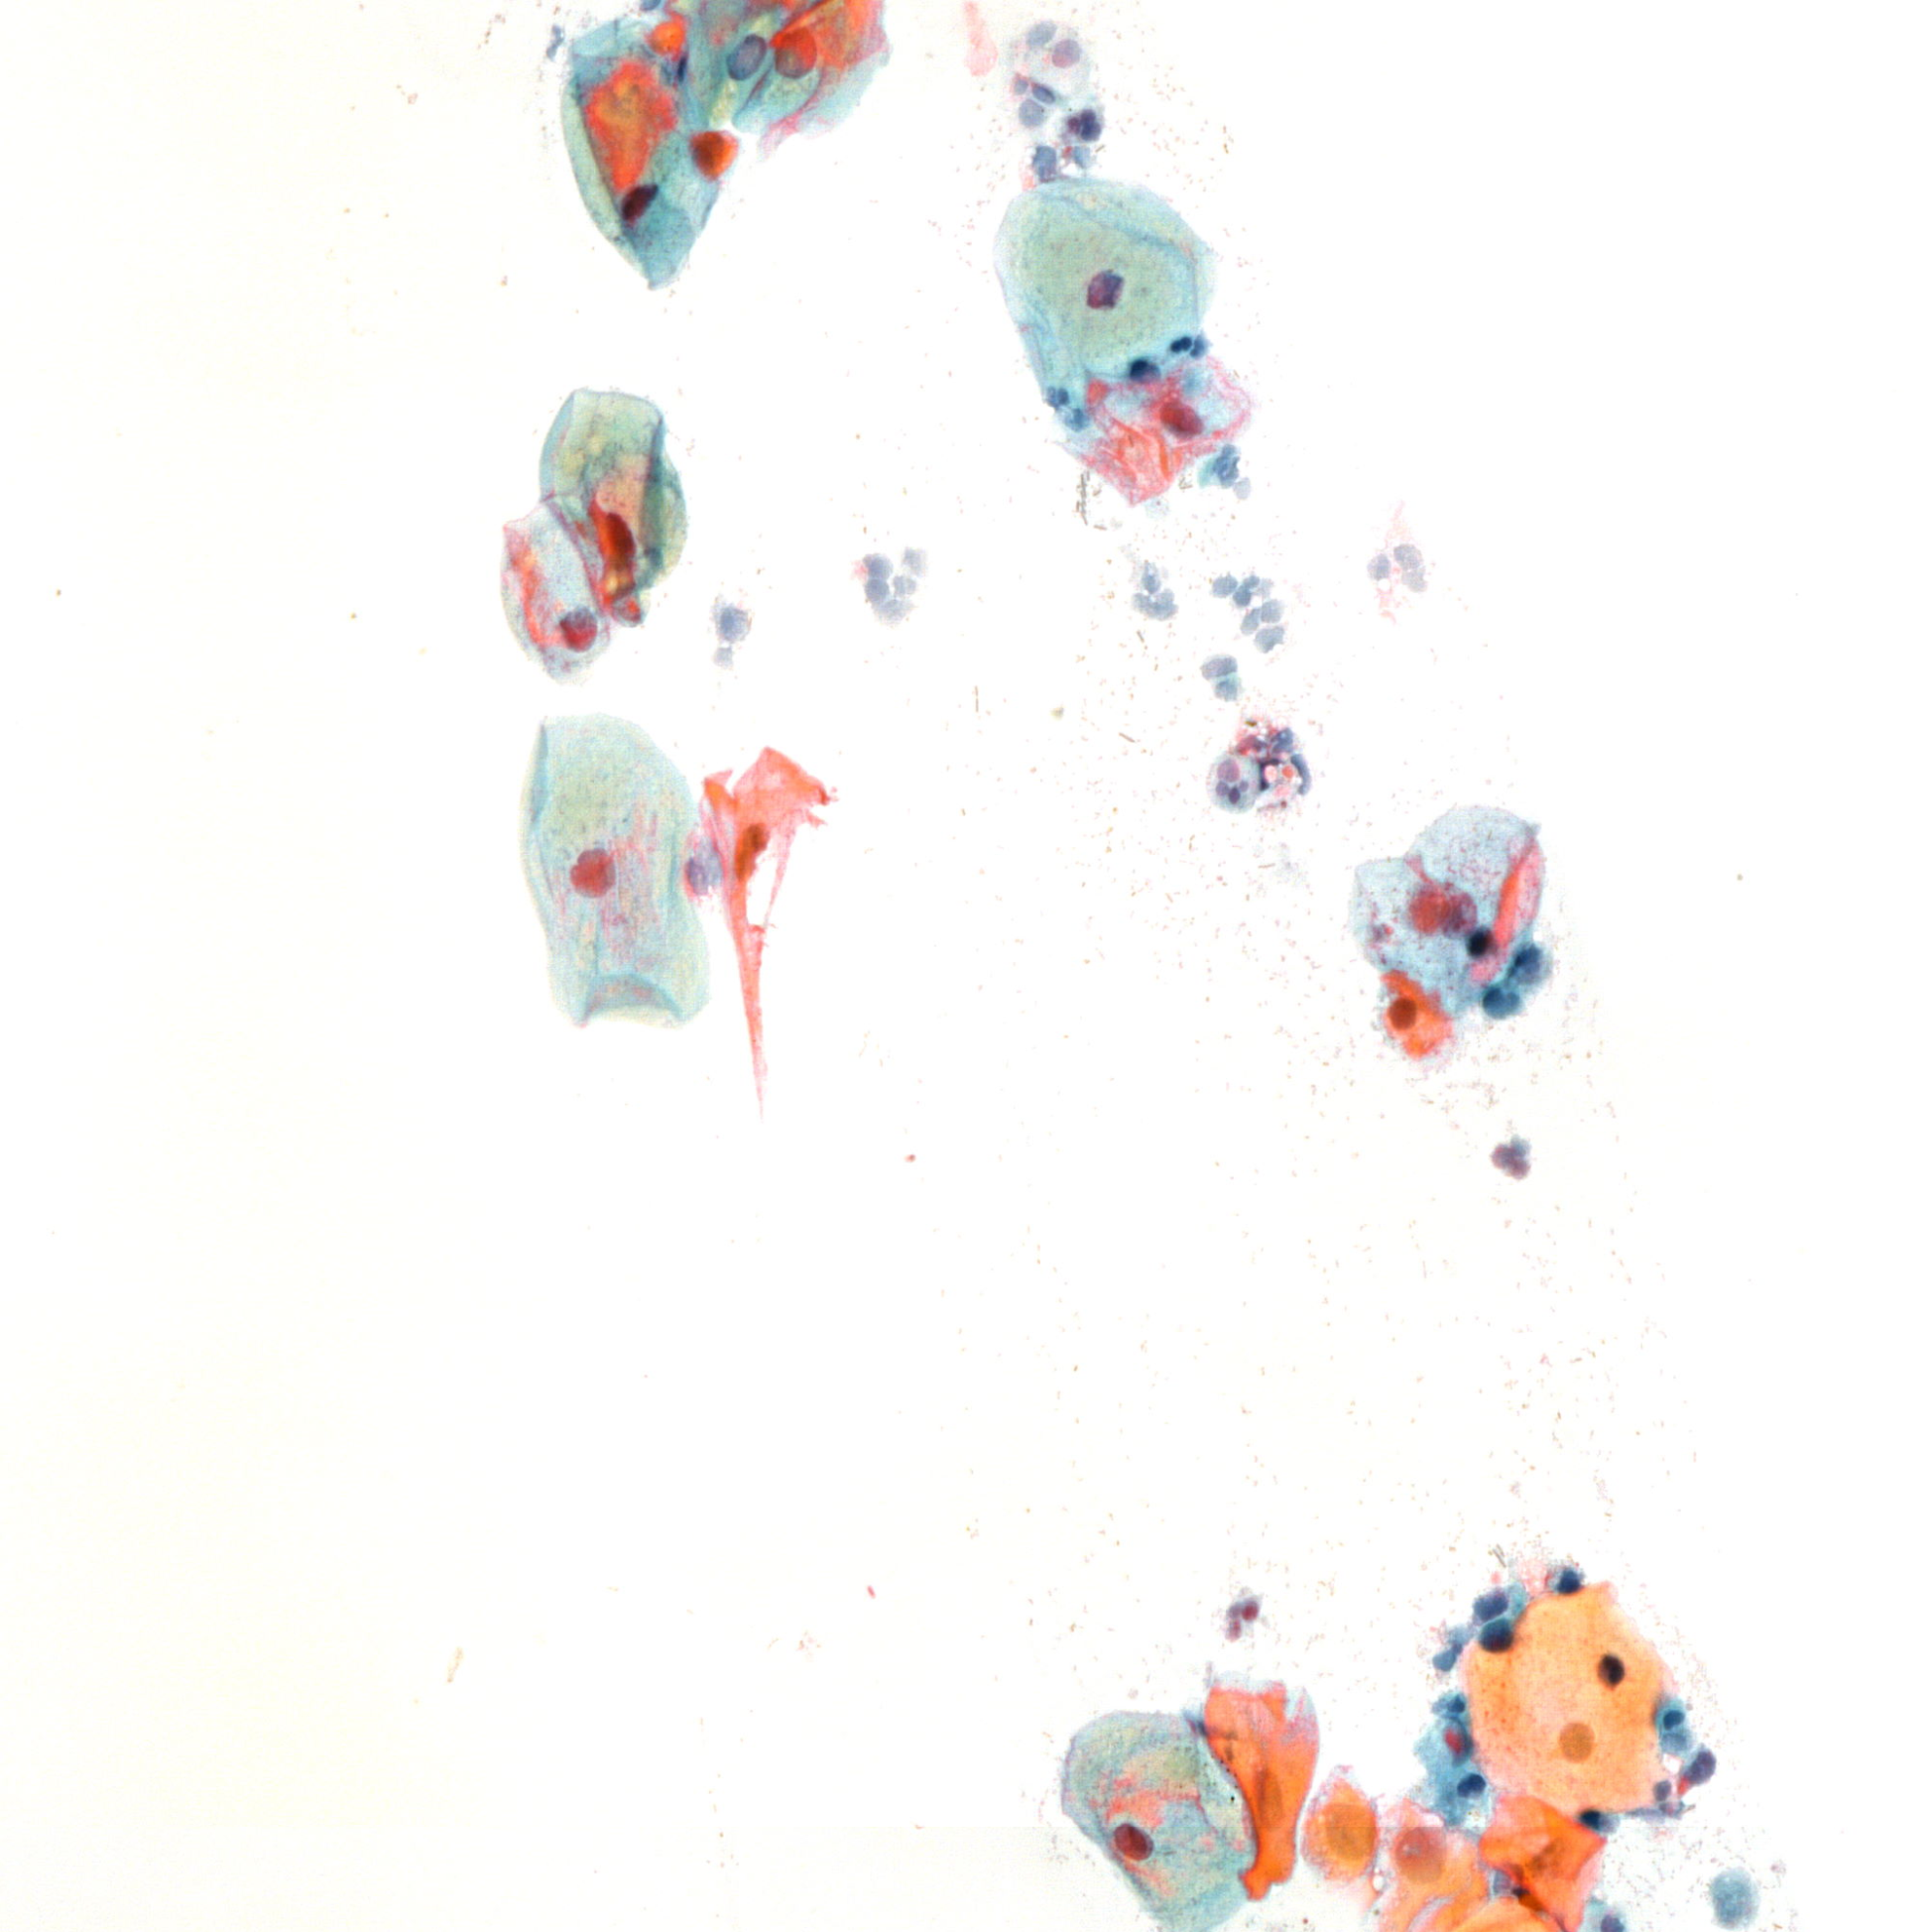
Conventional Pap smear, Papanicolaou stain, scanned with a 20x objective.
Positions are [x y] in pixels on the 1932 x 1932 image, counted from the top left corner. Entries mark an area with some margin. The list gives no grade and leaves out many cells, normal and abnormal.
- [829 24]: epithelial cell abnormality
- [624 508]: normal, NILM
- [1586 1657]: normal, NILM
- [1522 1857]: normal, NILM